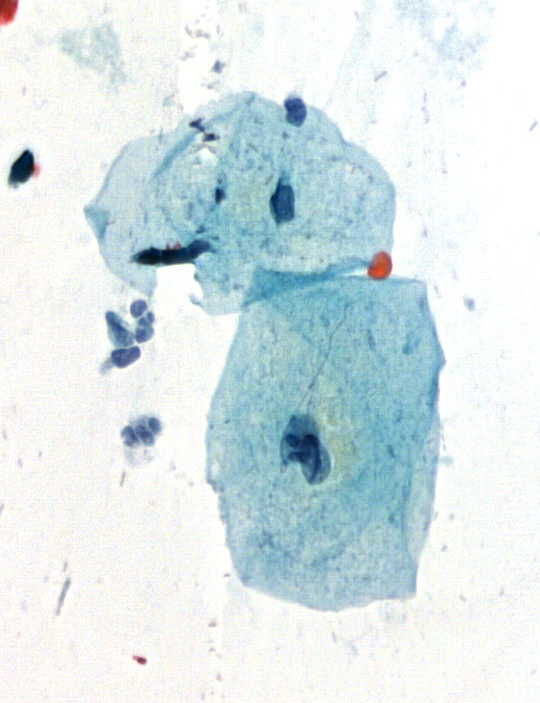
Digitized Pap smear, conventional preparation.
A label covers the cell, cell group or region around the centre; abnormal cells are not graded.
Screening result: no epithelial abnormality (NILM)